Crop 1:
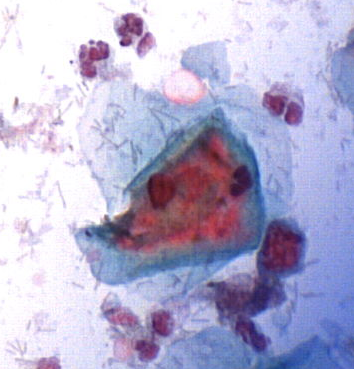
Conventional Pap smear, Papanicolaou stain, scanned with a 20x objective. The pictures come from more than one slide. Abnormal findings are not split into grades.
{"screening_result": "normal cells (NILM)"}
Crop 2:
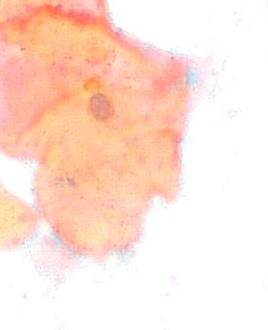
{"screening_result": "not interpretable"}
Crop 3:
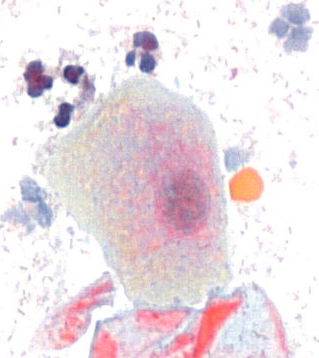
{"screening_result": "not interpretable"}
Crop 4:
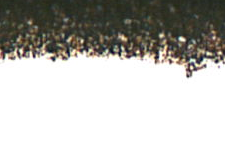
{"screening_result": "not interpretable"}
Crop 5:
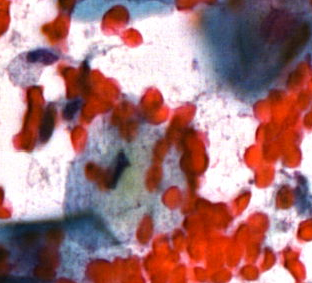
{"screening_result": "normal cells (NILM)"}
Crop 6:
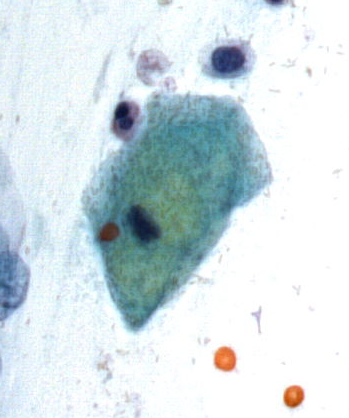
{"screening_result": "normal cells (NILM)"}